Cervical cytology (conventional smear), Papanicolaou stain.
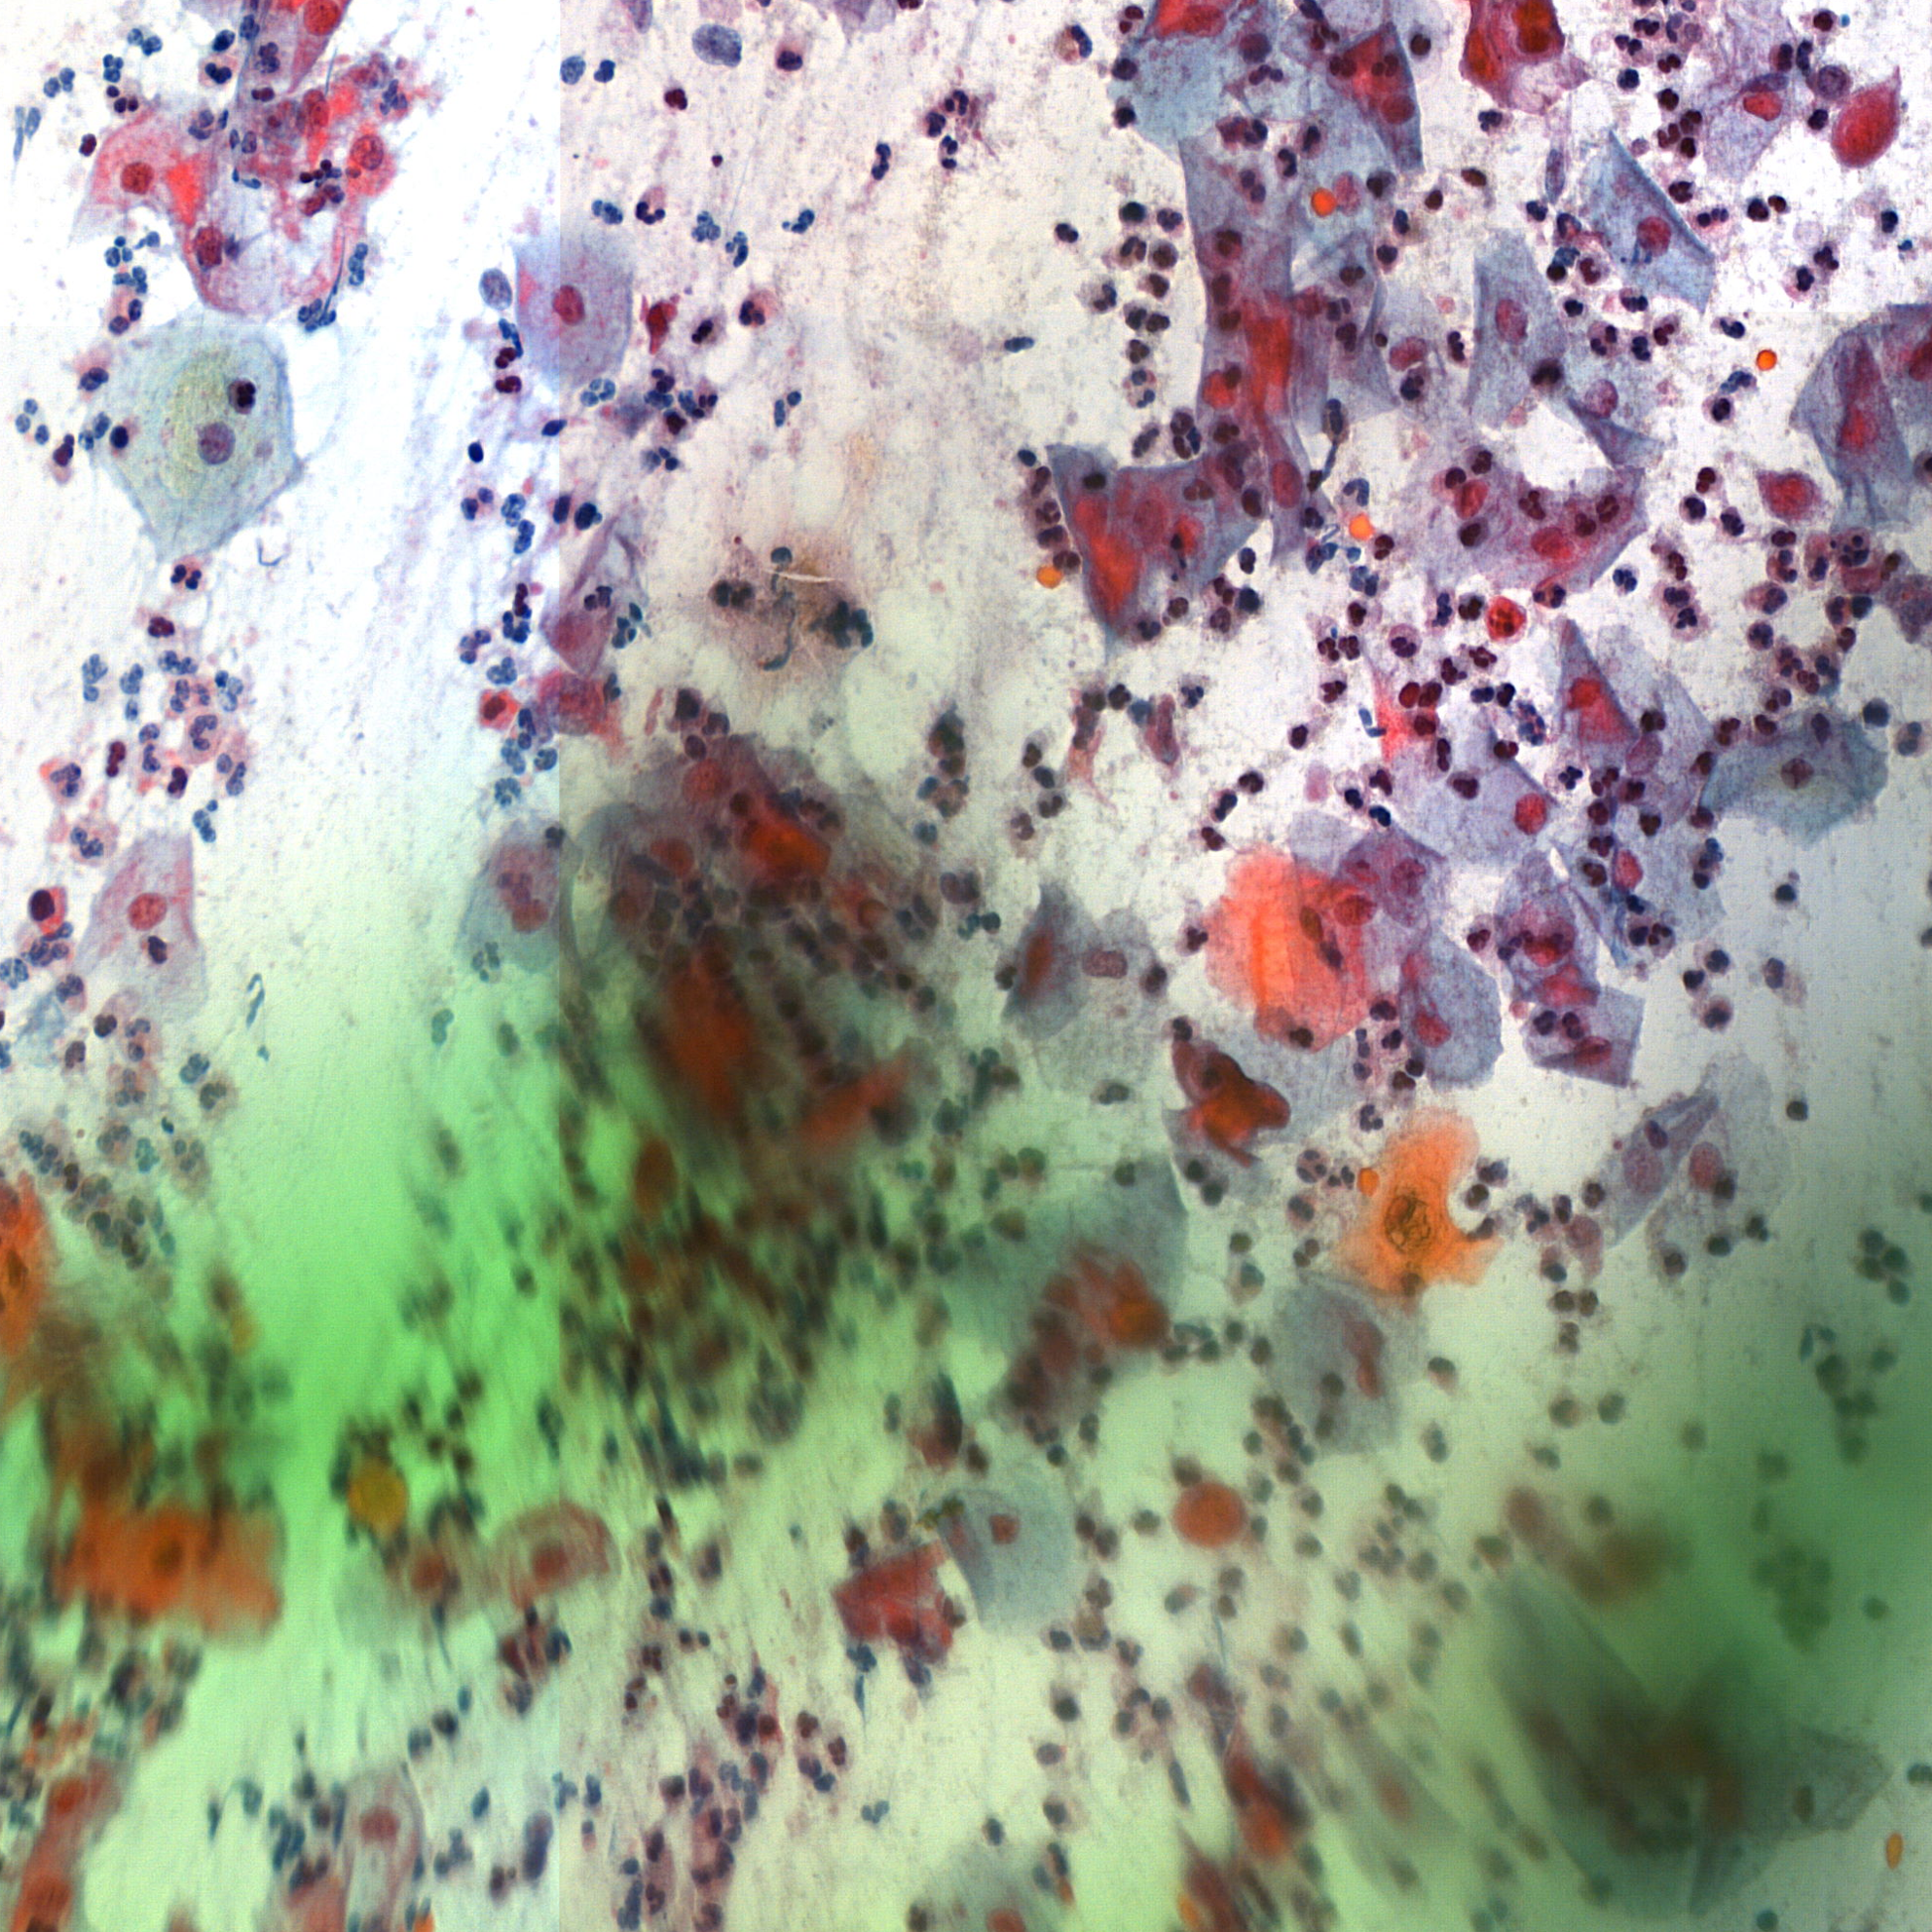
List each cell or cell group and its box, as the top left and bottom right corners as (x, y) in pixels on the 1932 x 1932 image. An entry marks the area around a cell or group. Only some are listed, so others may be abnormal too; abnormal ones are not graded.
Not interpretable at (1026, 0), (1360, 238)
Abnormal epithelial cells at (1476, 65), (1802, 396)
Not interpretable at (412, 753), (653, 990)
Not interpretable at (642, 936), (848, 1156)
Not interpretable at (1218, 1038), (1571, 1388)
Not interpretable at (0, 1069), (150, 1480)
Not interpretable at (760, 1433), (1041, 1769)